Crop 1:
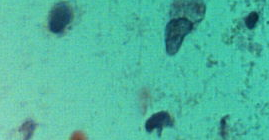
Digitized Pap smear, conventional preparation.
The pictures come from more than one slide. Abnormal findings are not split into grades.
Read as not interpretable.
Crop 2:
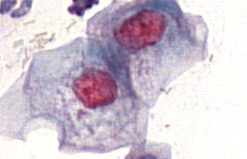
Epithelial cell abnormality.
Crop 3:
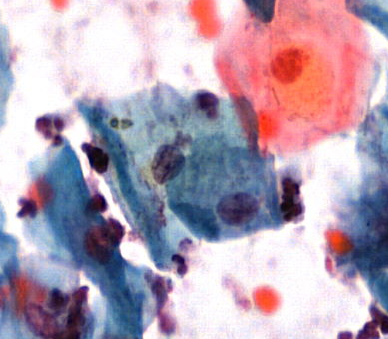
Seen here: epithelial cell abnormality.